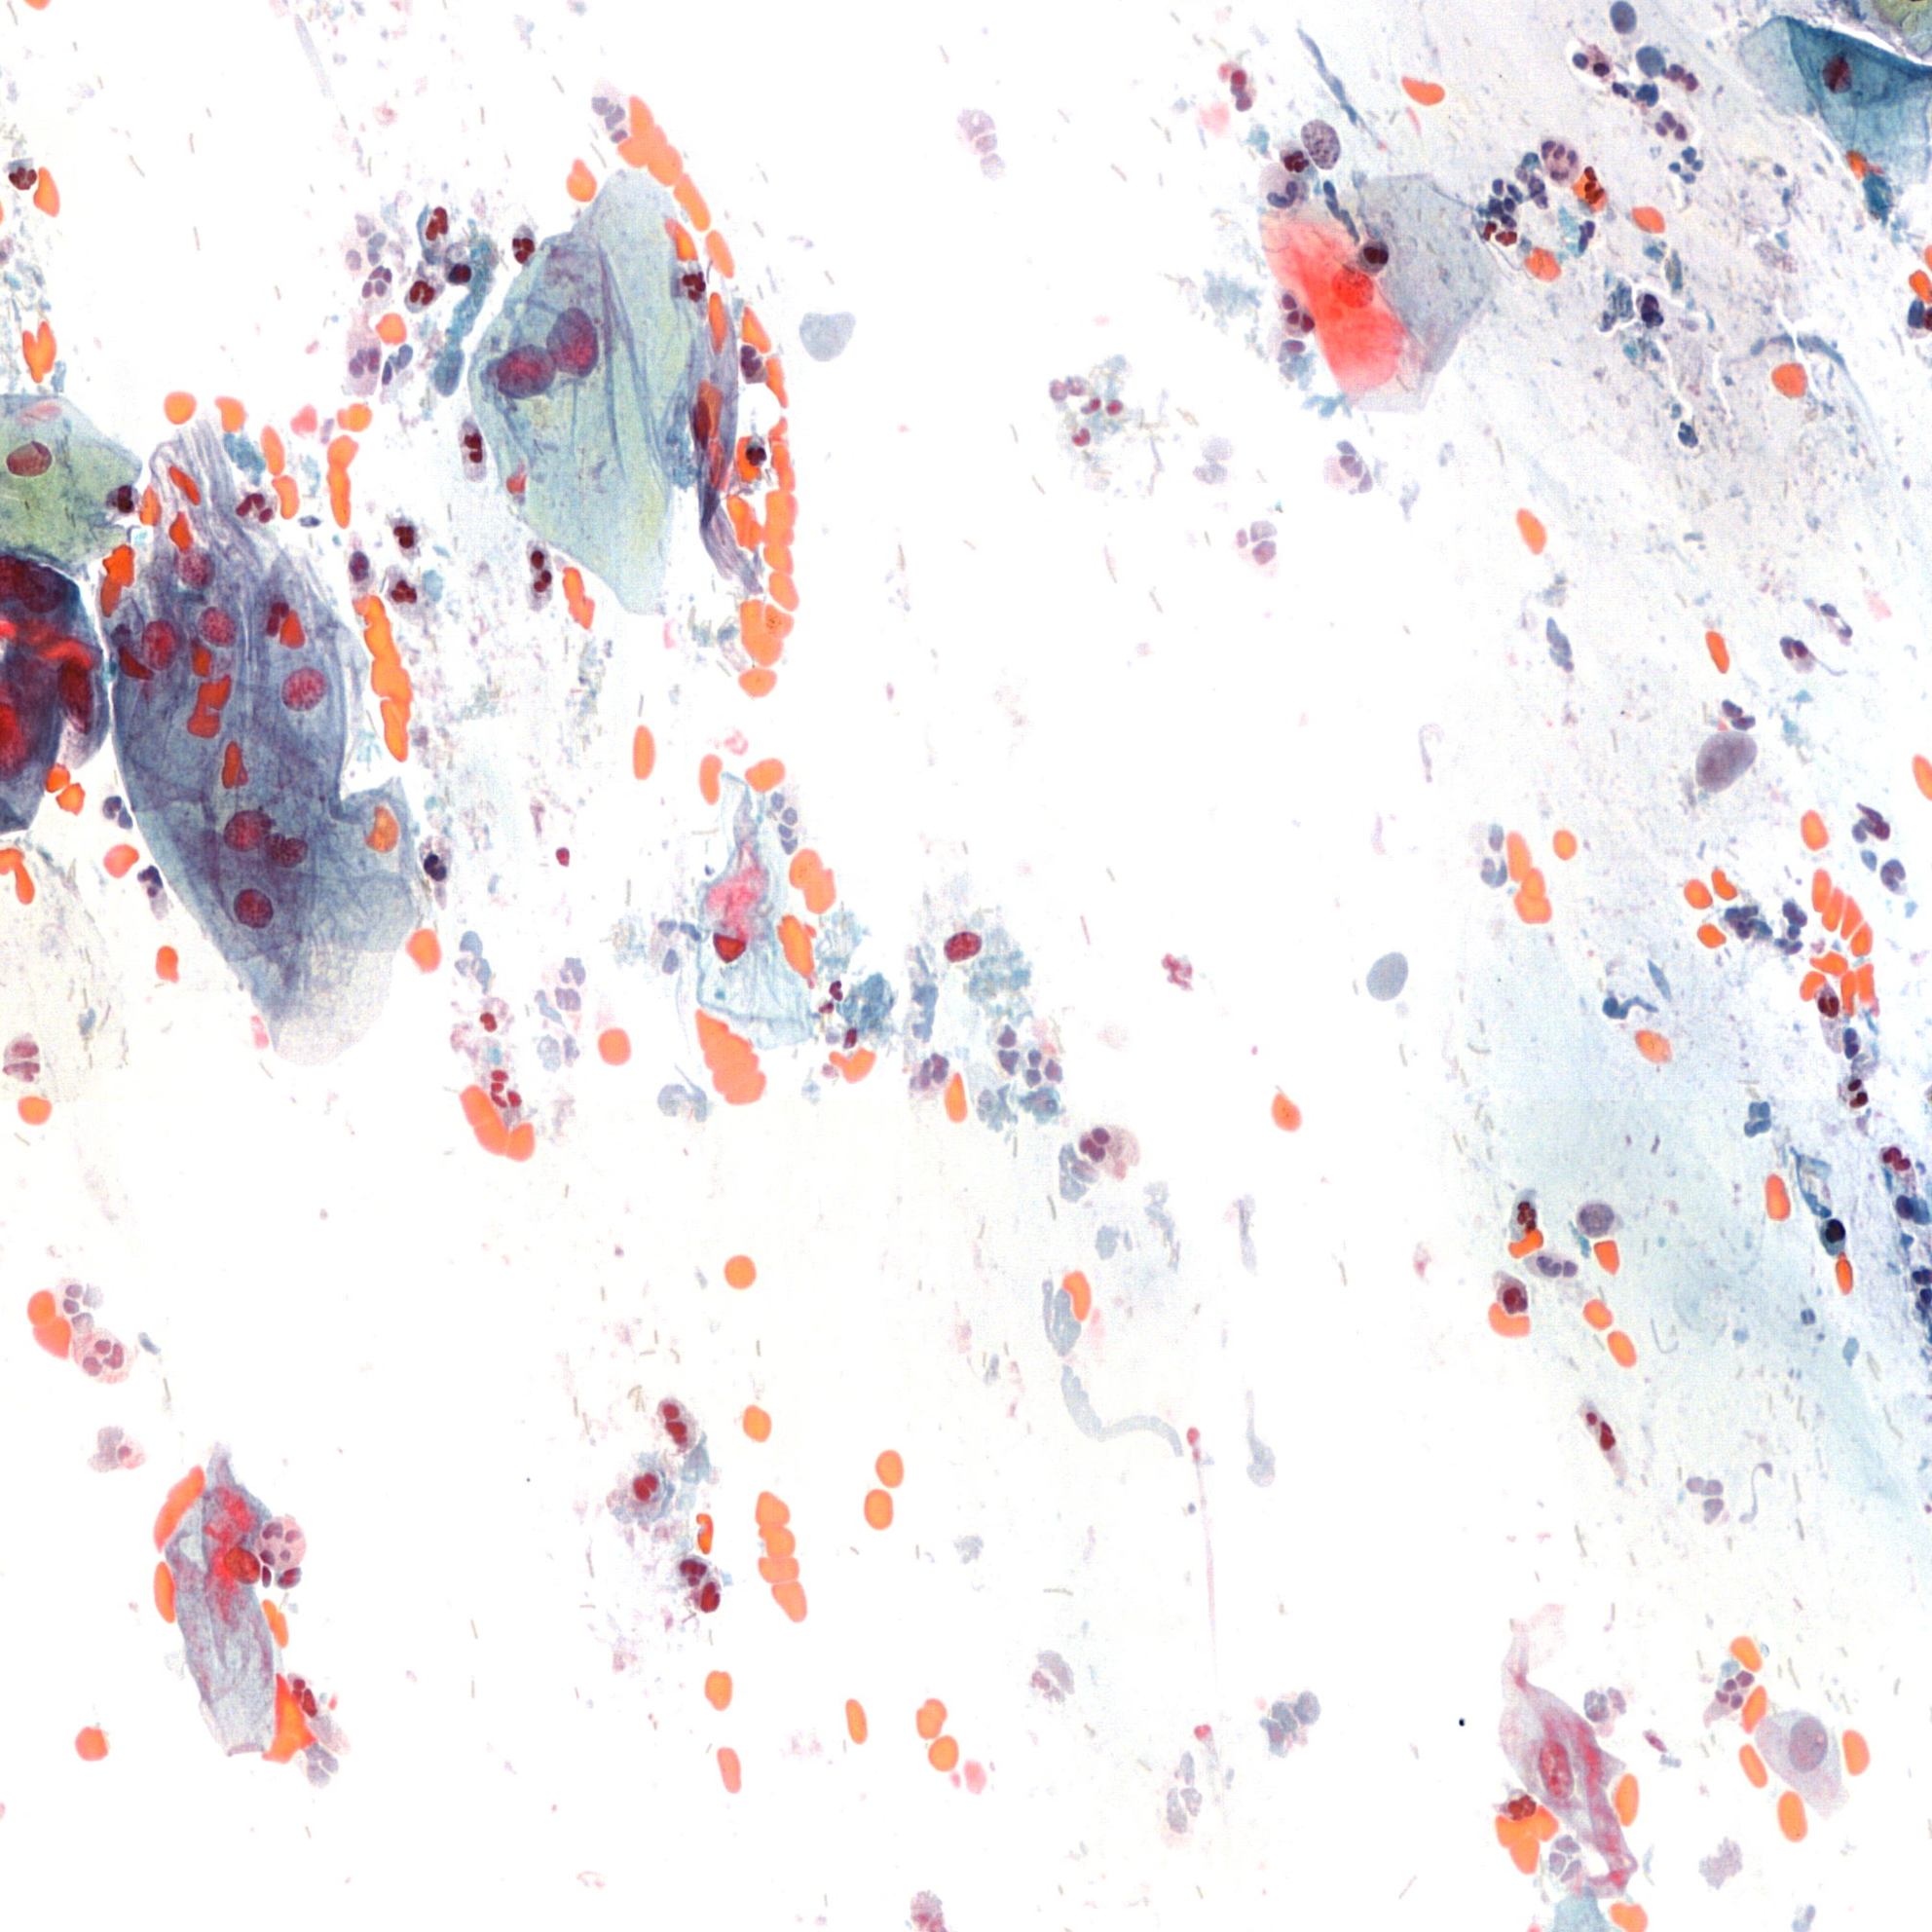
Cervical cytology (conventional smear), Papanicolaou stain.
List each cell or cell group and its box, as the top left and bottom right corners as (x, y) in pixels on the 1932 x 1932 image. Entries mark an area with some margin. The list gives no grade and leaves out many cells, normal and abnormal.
- (1222, 87), (1585, 456): not suitable for evaluation